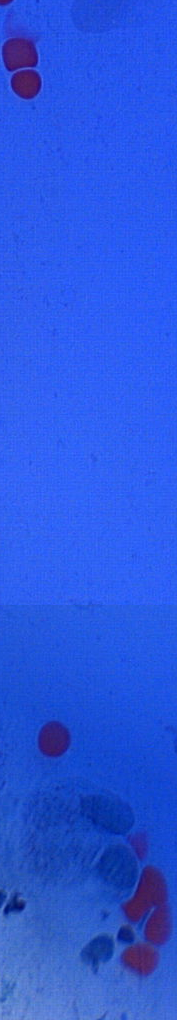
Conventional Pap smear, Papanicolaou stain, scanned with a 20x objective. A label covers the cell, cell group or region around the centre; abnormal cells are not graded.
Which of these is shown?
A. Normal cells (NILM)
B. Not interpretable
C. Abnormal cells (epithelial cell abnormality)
B. Not interpretable